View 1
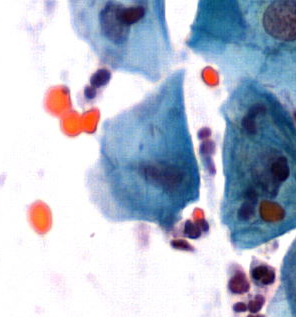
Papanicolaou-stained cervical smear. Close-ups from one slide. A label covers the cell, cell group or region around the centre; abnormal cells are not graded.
Abnormal epithelial cells.
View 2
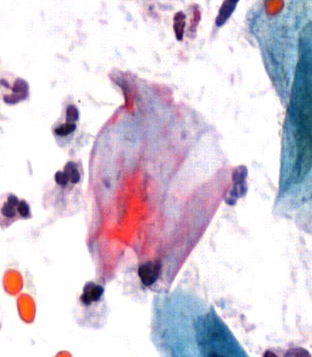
Read as normal, NILM.
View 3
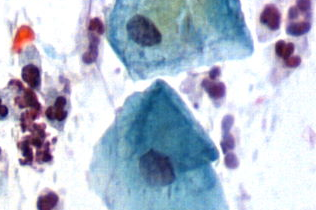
Read as normal, NILM.
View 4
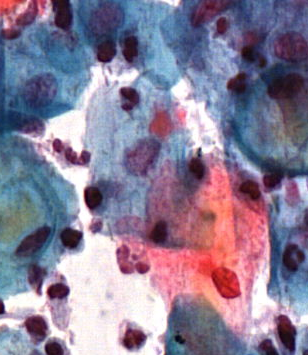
Read as normal, NILM.